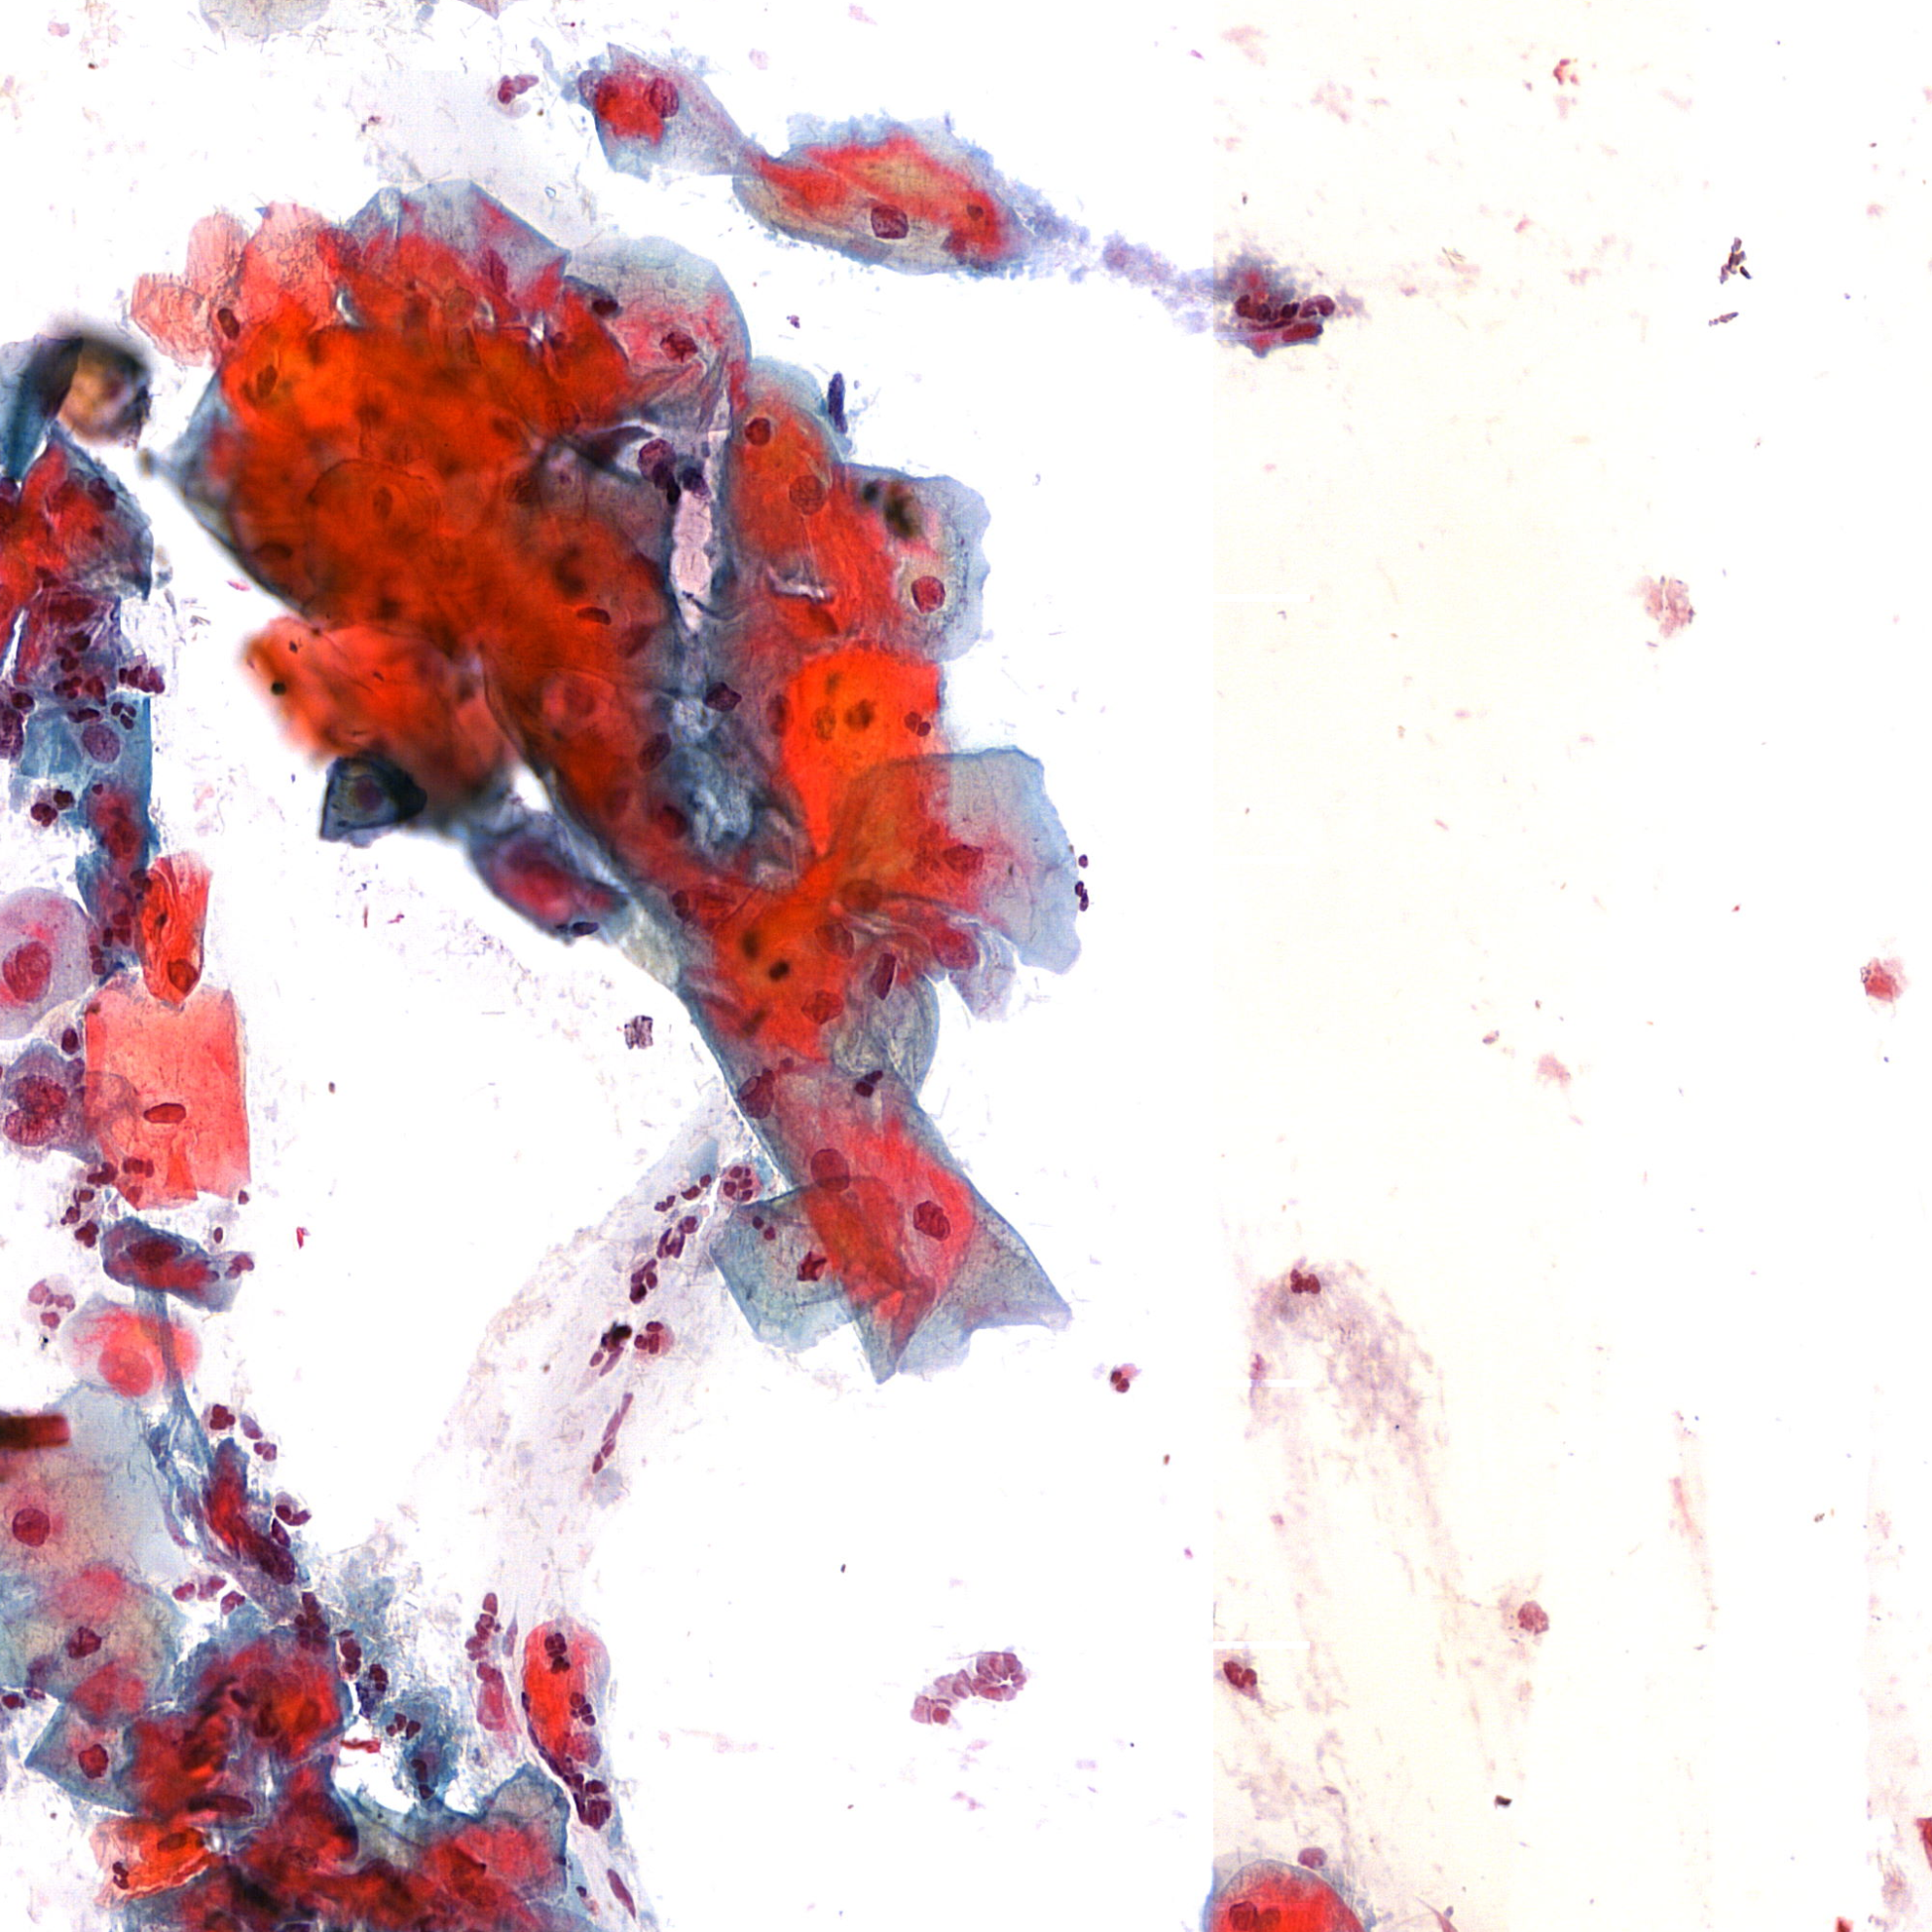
Papanicolaou-stained cervical smear.
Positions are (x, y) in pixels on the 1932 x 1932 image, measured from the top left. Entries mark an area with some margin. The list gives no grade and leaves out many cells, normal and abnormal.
1. No epithelial abnormality (NILM): (637, 137)
2. No epithelial abnormality (NILM): (906, 196)
3. Abnormal epithelial cells: (49, 952)
4. No epithelial abnormality (NILM): (96, 1585)